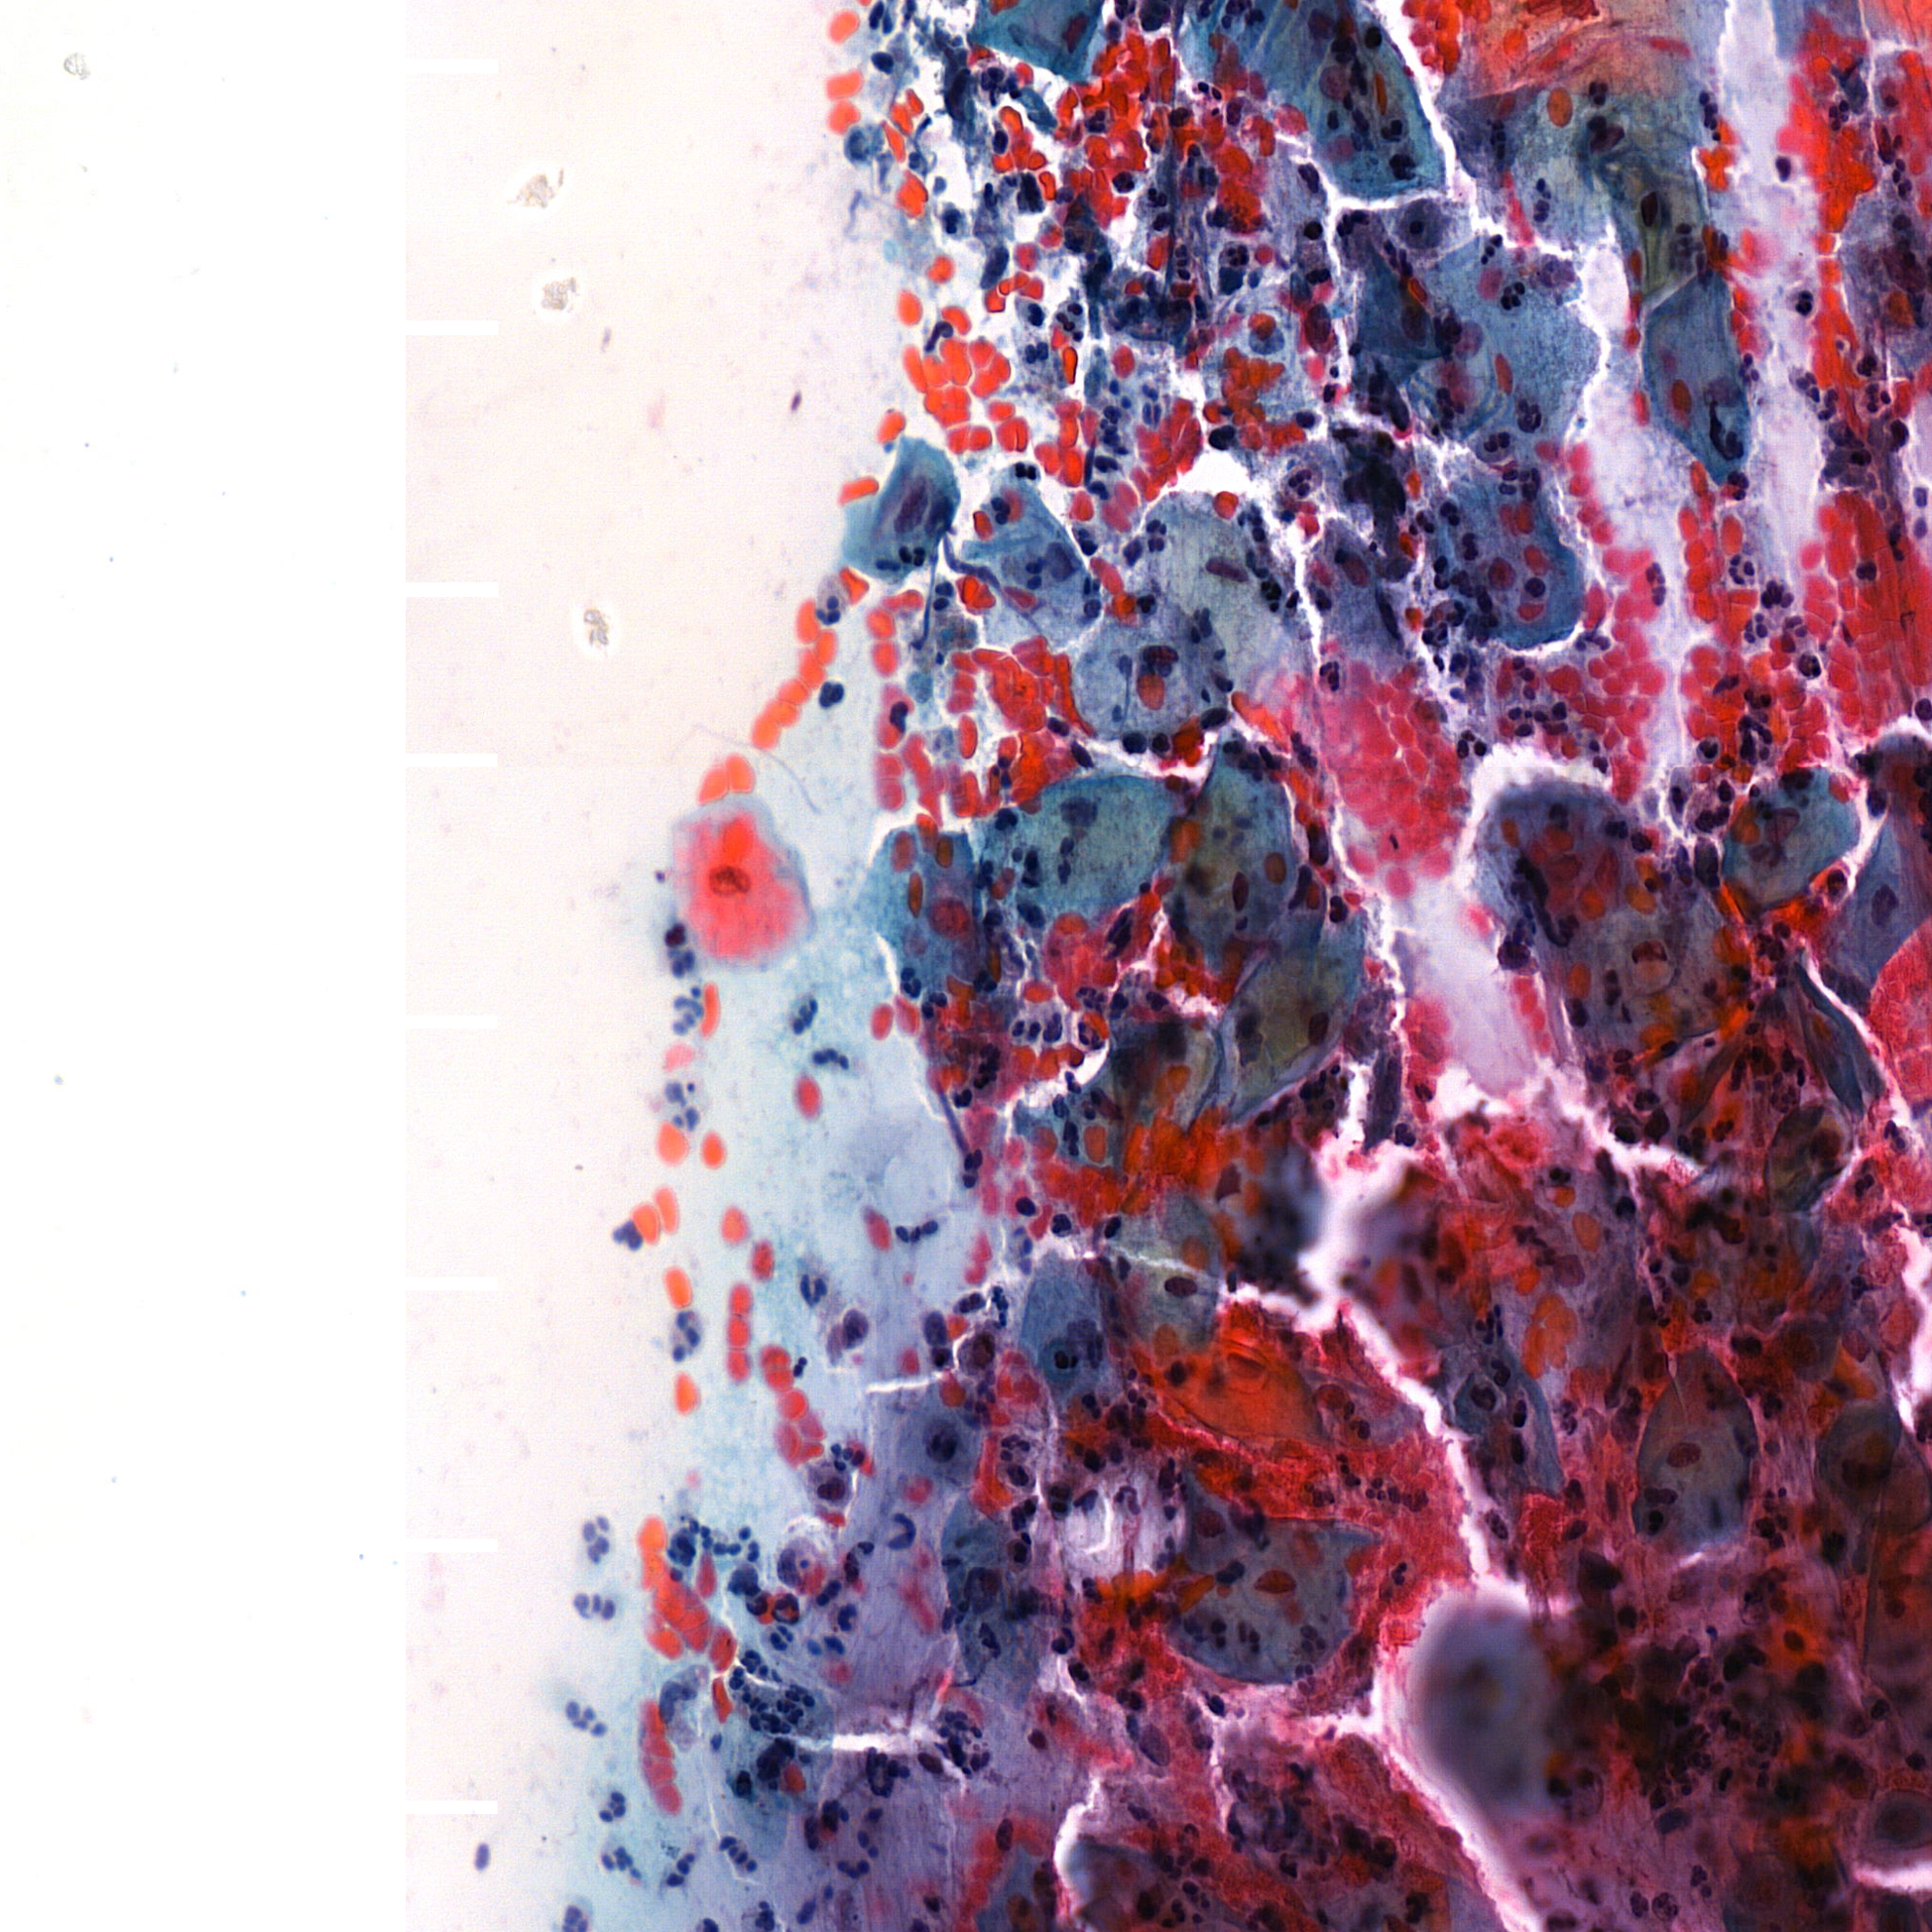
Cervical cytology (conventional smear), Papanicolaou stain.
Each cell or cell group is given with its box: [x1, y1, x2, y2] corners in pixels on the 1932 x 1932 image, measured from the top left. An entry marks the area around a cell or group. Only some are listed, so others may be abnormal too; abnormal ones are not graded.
Negative for intraepithelial lesion or malignancy (NILM) at [1218, 434, 1489, 715]
Negative for intraepithelial lesion or malignancy (NILM) at [1047, 688, 1273, 901]